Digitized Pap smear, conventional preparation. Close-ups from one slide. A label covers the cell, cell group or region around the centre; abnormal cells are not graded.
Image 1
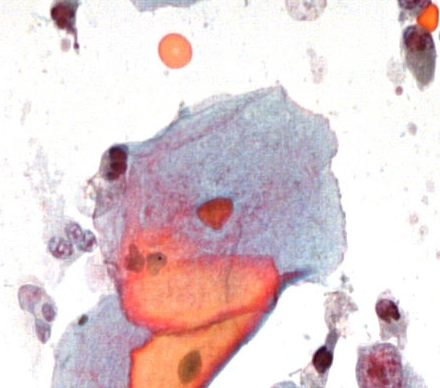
Seen here: negative for intraepithelial lesion or malignancy (NILM).
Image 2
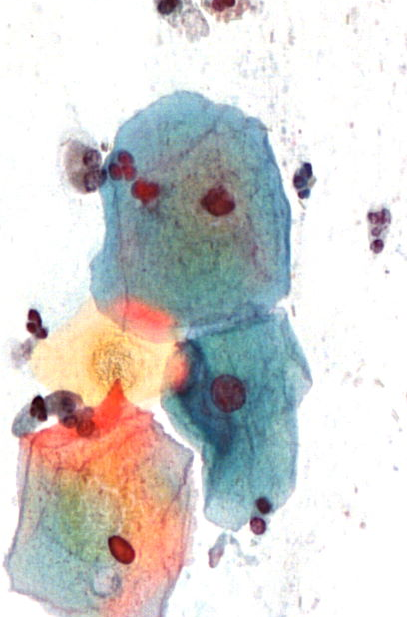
Negative for intraepithelial lesion or malignancy (NILM).